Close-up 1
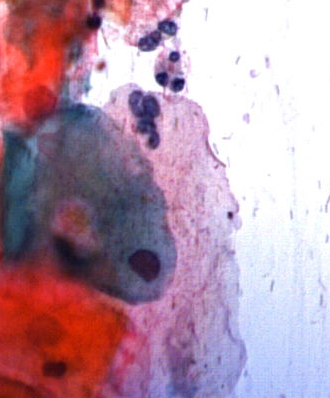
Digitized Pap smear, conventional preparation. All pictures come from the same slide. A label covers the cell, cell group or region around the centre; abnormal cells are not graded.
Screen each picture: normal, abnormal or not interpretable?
Classified as normal, NILM.
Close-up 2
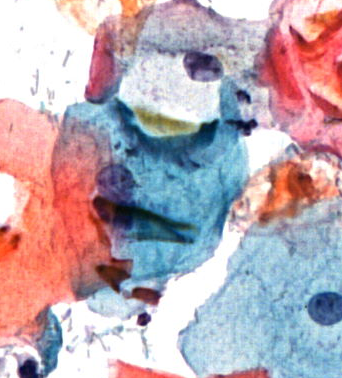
Interpretation: normal, NILM.
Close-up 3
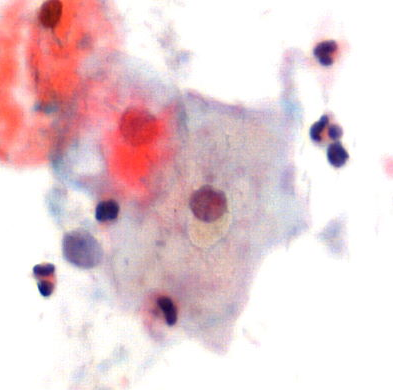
Normal, NILM.
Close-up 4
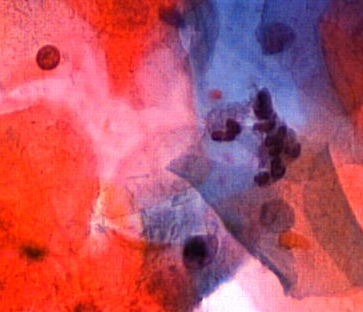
Read as normal, NILM.